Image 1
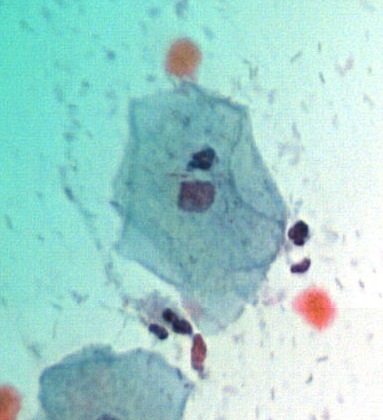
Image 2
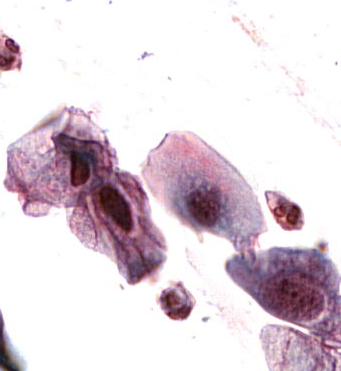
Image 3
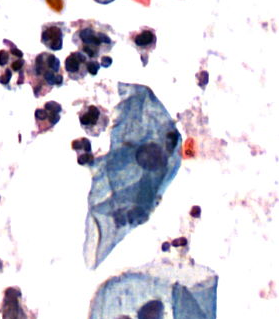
Digitized Pap smear, conventional preparation.
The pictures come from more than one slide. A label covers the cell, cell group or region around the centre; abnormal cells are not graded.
Image 1: no epithelial abnormality (NILM)
Image 2: abnormal cells (epithelial cell abnormality)
Image 3: no epithelial abnormality (NILM)